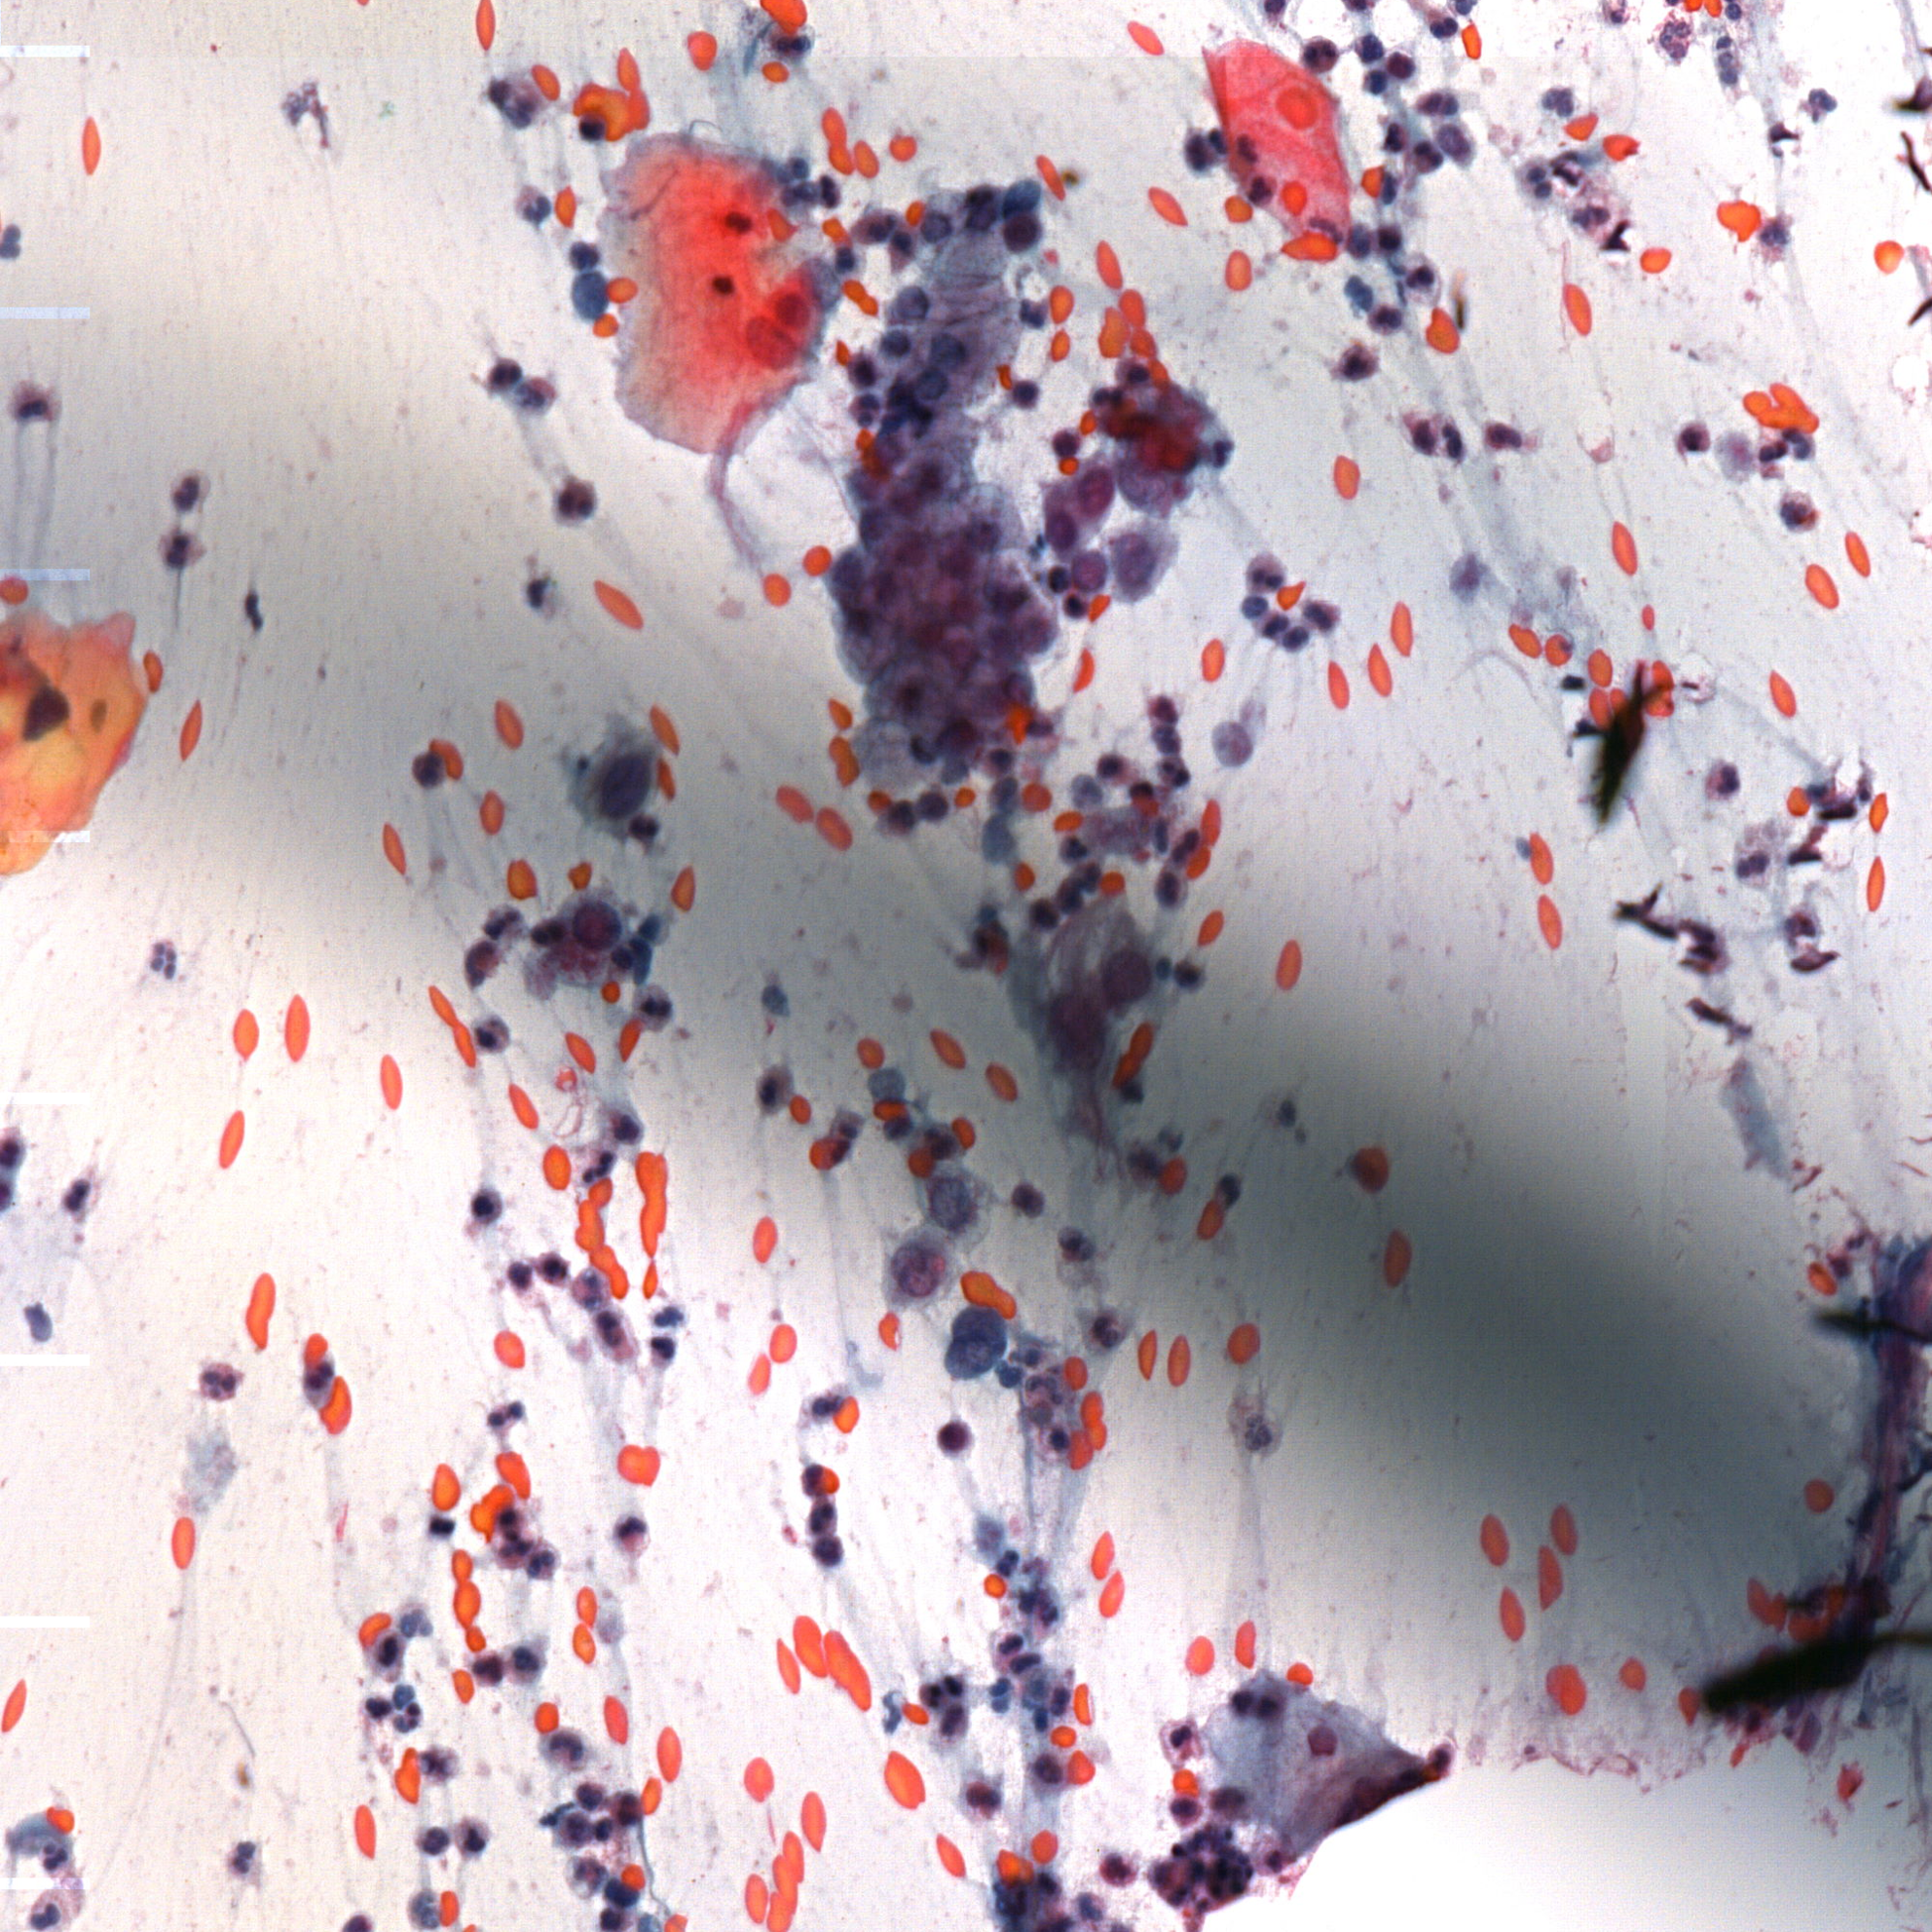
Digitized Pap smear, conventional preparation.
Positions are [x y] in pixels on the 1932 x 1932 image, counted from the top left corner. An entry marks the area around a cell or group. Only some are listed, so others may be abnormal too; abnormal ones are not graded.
Negative for intraepithelial lesion or malignancy (NILM) at [1288 174]
Epithelial cell abnormality at [77 741]